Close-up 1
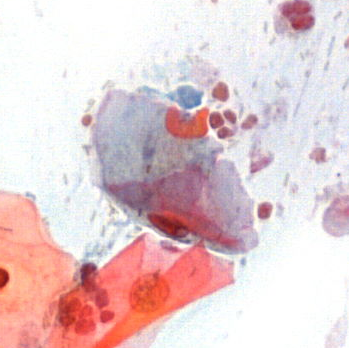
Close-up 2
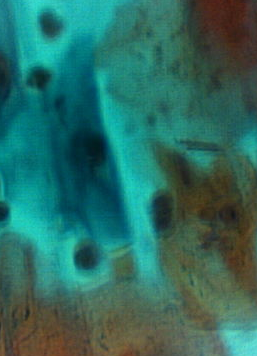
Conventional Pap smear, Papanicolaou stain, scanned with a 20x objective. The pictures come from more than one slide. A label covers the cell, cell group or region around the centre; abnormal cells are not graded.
Close-up 1: not suitable for evaluation
Close-up 2: not suitable for evaluation